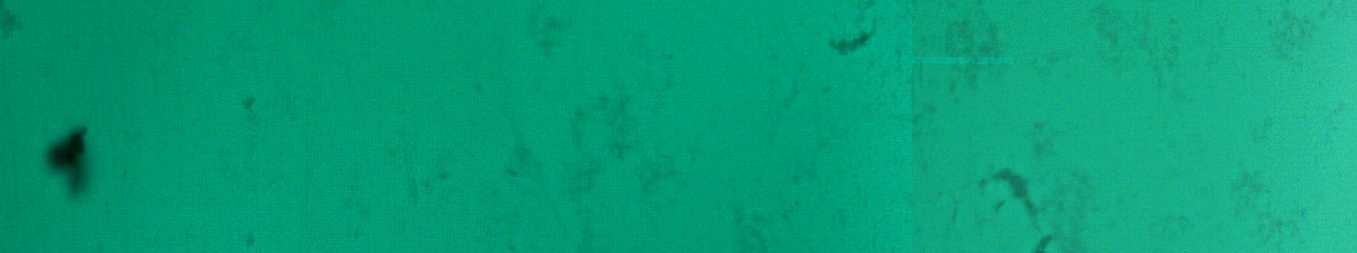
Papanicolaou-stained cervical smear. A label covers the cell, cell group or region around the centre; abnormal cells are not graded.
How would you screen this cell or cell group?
Interpretation: not interpretable.